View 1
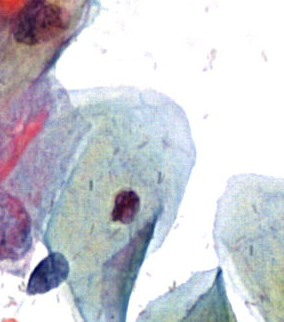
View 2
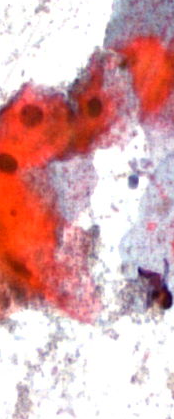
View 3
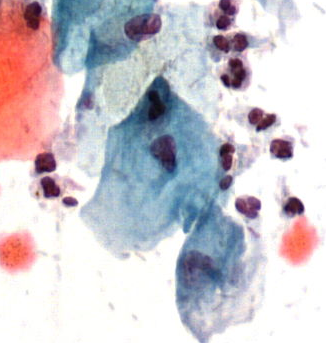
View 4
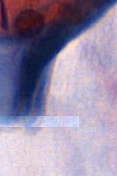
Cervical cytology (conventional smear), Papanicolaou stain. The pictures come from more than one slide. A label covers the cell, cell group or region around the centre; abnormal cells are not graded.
{"view_1": "normal cells (NILM)", "view_2": "normal cells (NILM)", "view_3": "normal cells (NILM)", "view_4": "not interpretable"}